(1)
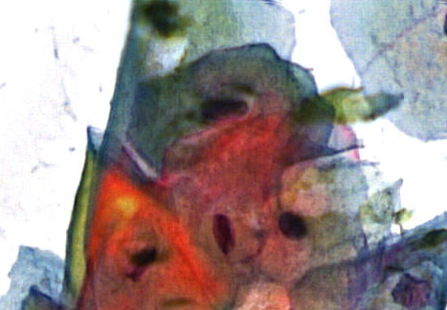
Cervical cytology (conventional smear), Papanicolaou stain.
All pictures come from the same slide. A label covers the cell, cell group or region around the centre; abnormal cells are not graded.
Classified as normal, NILM.
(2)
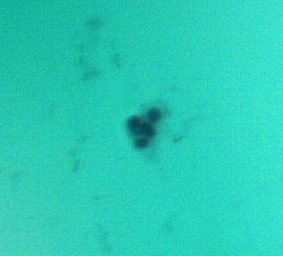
Read as not interpretable.
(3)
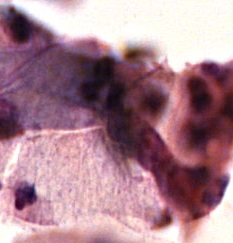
Interpretation: not interpretable.
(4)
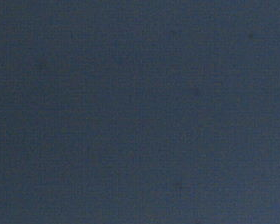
Classified as not interpretable.
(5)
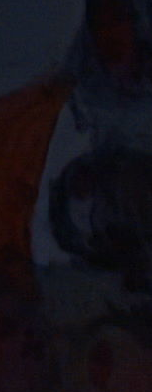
Not interpretable.
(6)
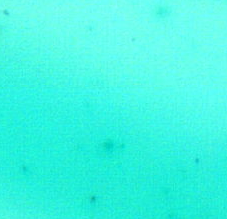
Read as not interpretable.